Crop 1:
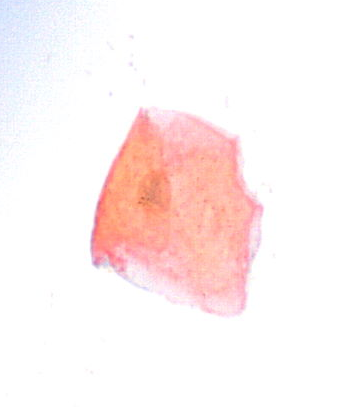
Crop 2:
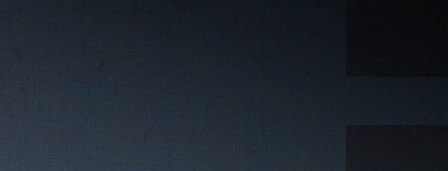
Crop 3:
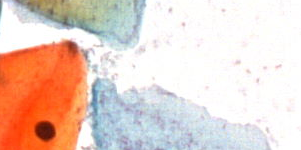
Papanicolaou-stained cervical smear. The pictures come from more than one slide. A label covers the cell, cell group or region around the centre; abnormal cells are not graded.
Crop 1: not interpretable
Crop 2: not interpretable
Crop 3: normal, NILM